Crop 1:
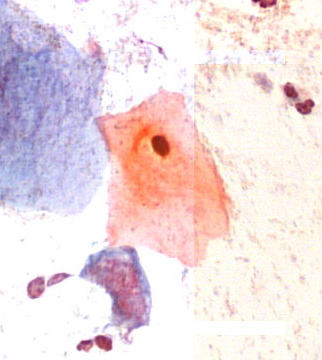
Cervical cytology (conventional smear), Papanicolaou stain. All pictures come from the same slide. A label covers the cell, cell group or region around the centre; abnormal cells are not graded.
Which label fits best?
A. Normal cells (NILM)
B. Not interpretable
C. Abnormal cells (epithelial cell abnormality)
A. Normal cells (NILM)
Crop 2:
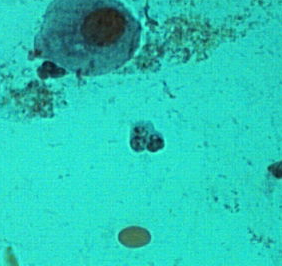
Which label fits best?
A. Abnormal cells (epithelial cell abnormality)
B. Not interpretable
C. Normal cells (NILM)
A. Abnormal cells (epithelial cell abnormality)
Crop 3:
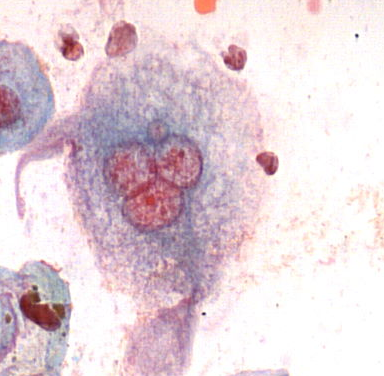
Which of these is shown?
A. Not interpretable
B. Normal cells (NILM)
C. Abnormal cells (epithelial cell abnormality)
C. Abnormal cells (epithelial cell abnormality)